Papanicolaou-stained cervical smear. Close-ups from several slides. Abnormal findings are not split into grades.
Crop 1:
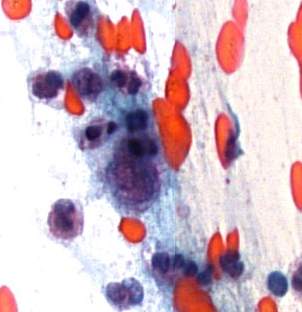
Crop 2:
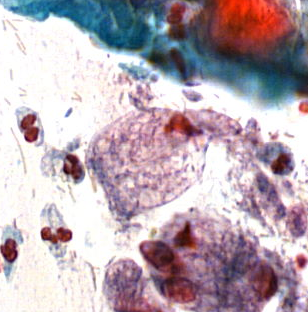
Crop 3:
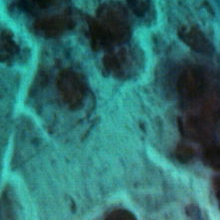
Crop 1: epithelial cell abnormality
Crop 2: no epithelial abnormality (NILM)
Crop 3: not suitable for evaluation